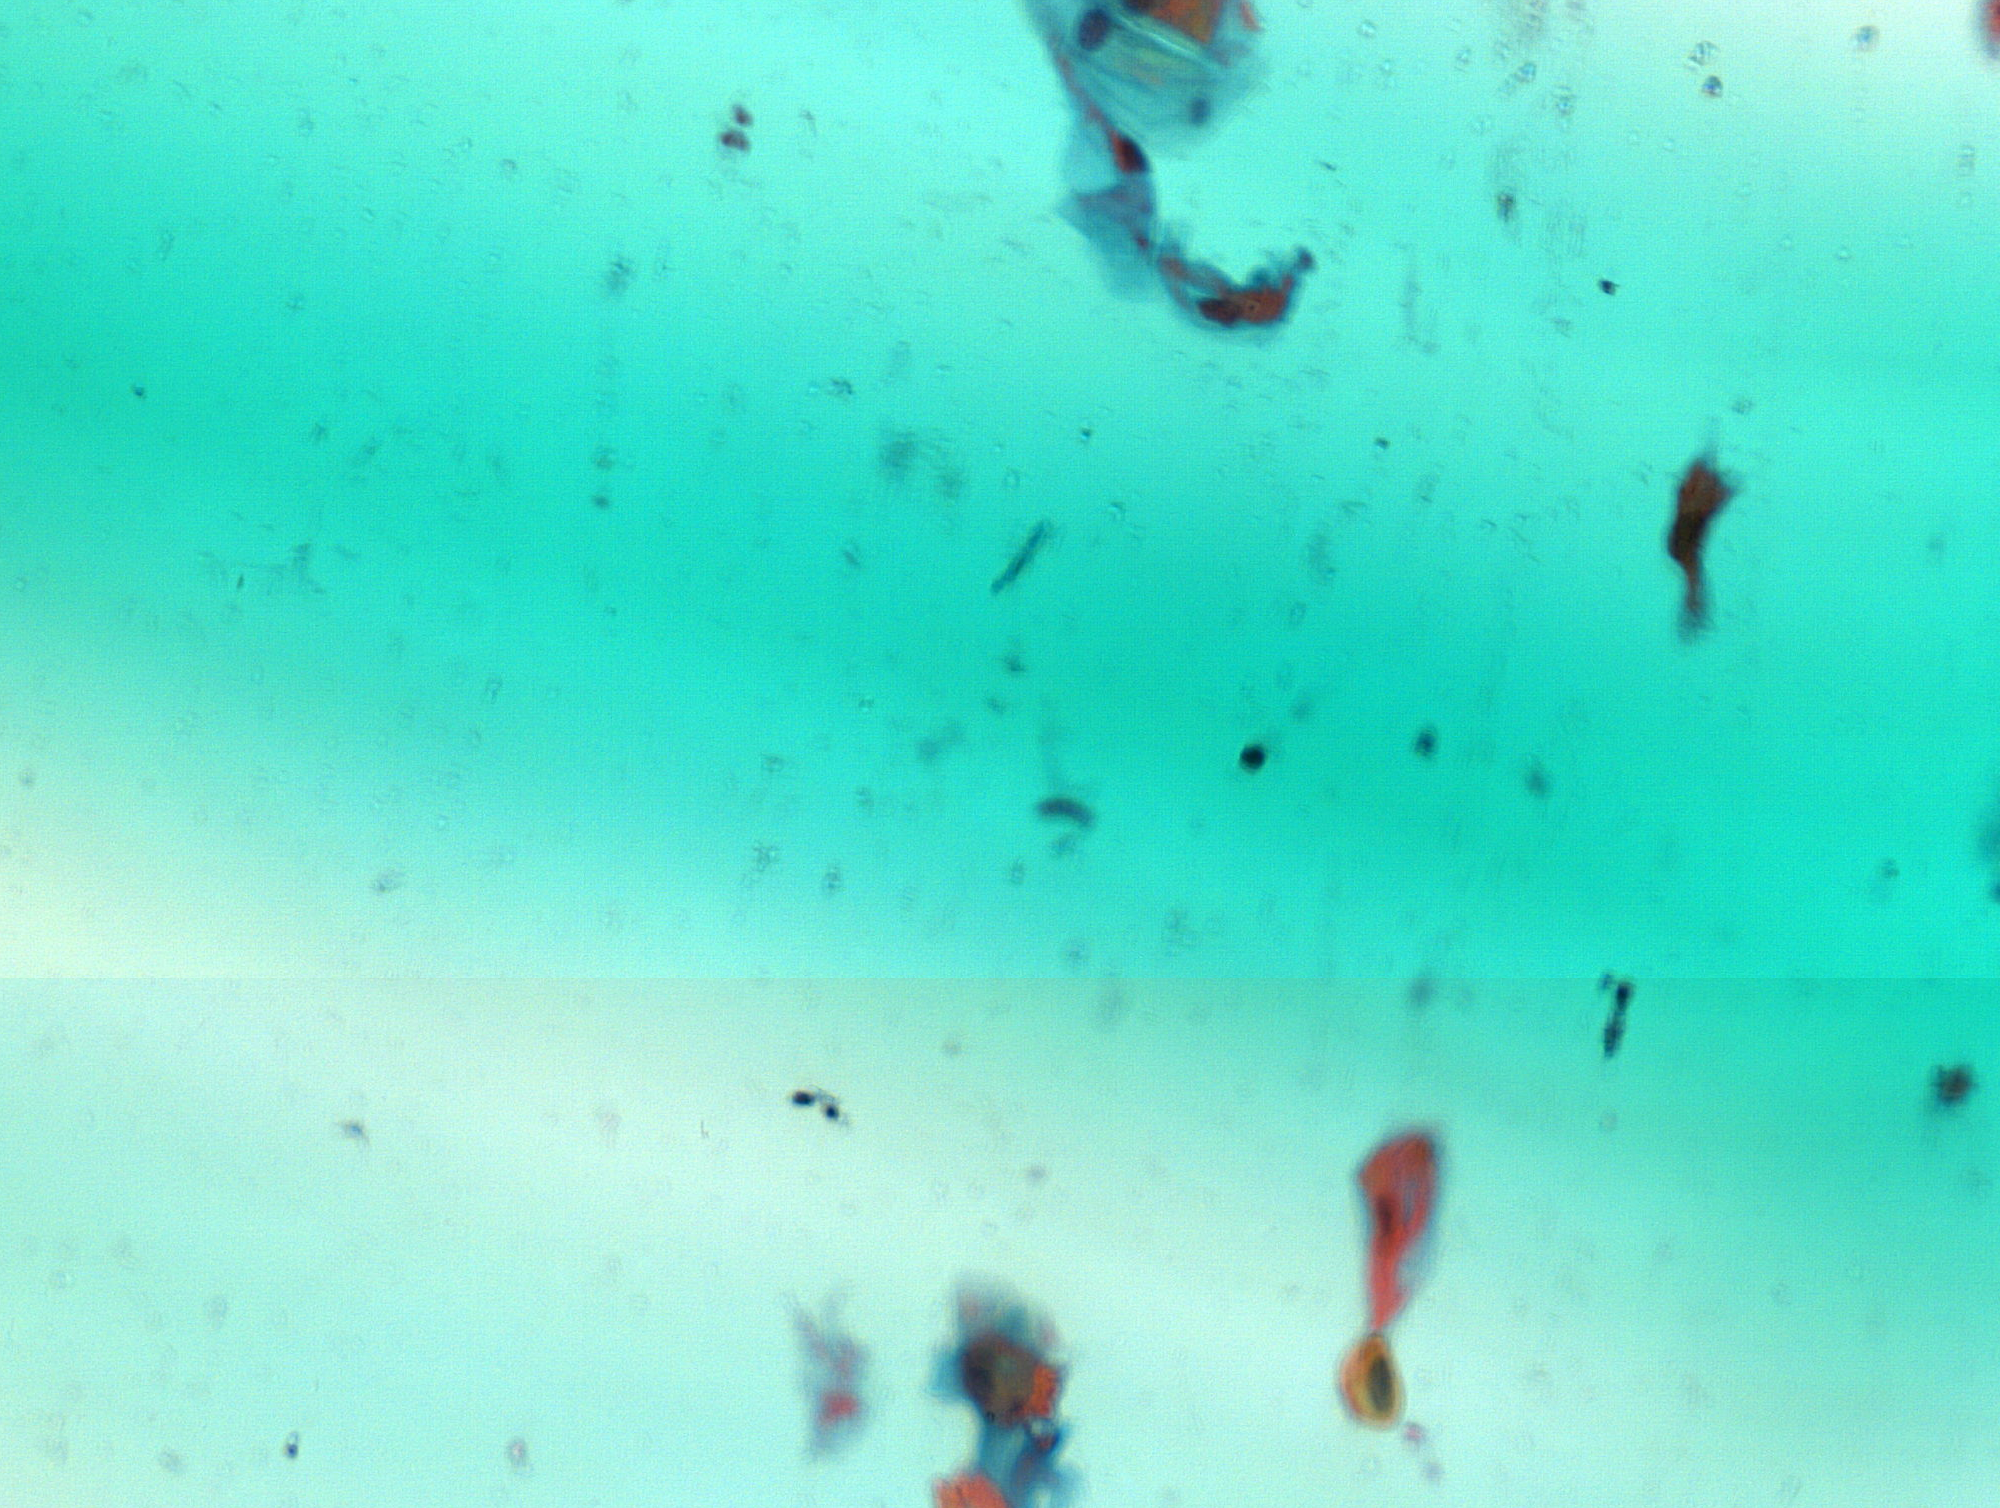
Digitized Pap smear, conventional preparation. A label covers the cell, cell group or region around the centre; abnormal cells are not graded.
Not suitable for evaluation.